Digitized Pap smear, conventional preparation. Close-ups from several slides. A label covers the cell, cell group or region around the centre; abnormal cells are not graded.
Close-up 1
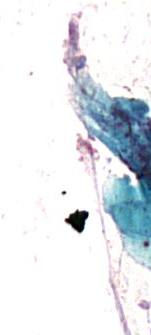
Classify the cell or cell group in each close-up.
Not suitable for evaluation.
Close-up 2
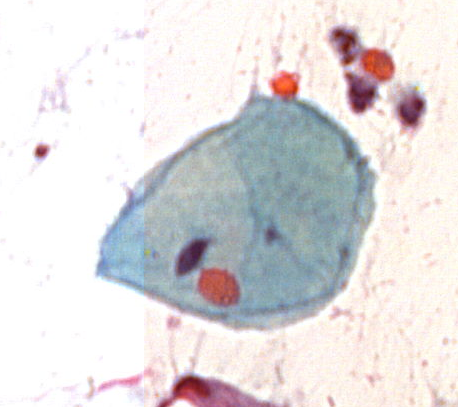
Read as normal, NILM.
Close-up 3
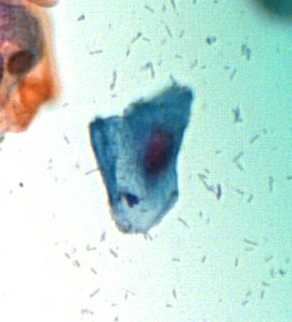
Read as normal, NILM.
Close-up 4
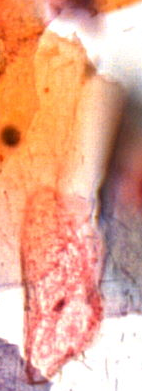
Seen here: normal, NILM.
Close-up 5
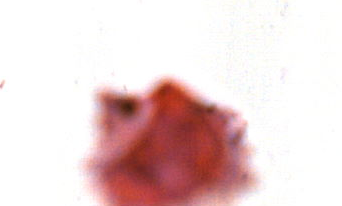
Seen here: not suitable for evaluation.
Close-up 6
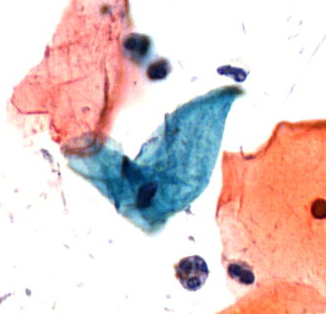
Read as normal, NILM.